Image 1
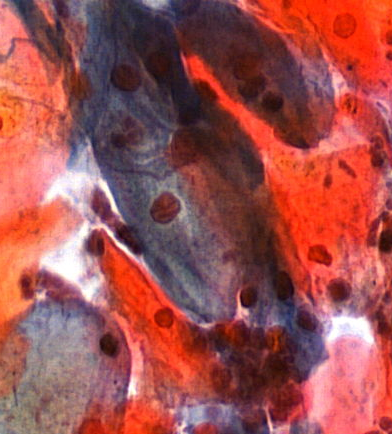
Conventional Pap smear, Papanicolaou stain, scanned with a 20x objective.
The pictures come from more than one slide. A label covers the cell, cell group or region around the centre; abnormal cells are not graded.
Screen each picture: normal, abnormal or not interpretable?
Seen here: negative for intraepithelial lesion or malignancy (NILM).
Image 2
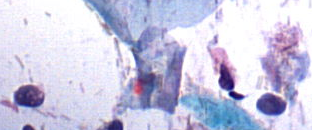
Negative for intraepithelial lesion or malignancy (NILM).
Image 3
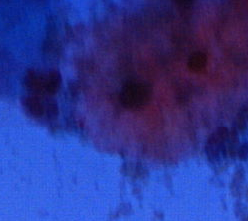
Seen here: unsuitable for assessment.